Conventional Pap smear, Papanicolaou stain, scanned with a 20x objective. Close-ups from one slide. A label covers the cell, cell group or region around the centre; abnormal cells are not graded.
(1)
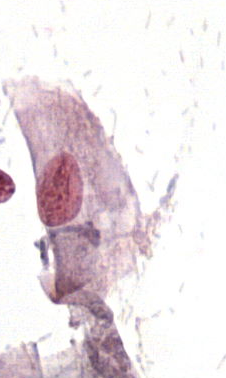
Screening result: epithelial cell abnormality
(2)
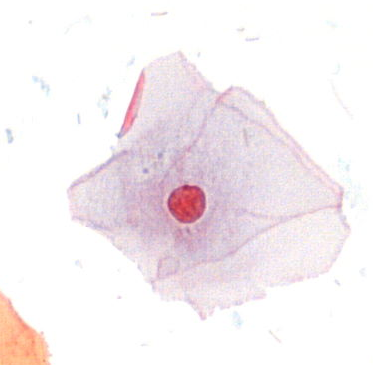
Screening result: normal cells (NILM)
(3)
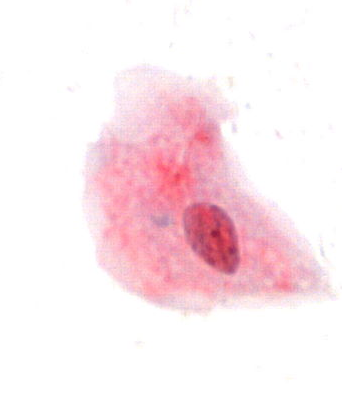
Screening result: epithelial cell abnormality
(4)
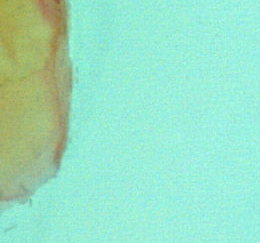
Screening result: not interpretable
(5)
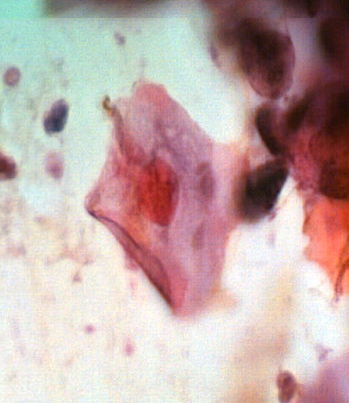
Screening result: epithelial cell abnormality